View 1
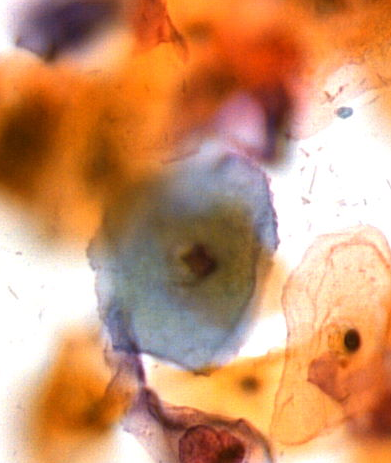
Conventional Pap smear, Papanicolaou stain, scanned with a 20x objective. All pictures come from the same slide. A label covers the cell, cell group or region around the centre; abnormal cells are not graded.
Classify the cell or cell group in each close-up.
No epithelial abnormality (NILM).
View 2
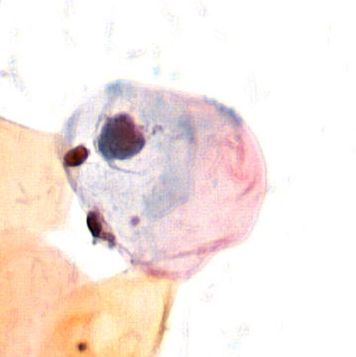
Read as abnormal epithelial cells.
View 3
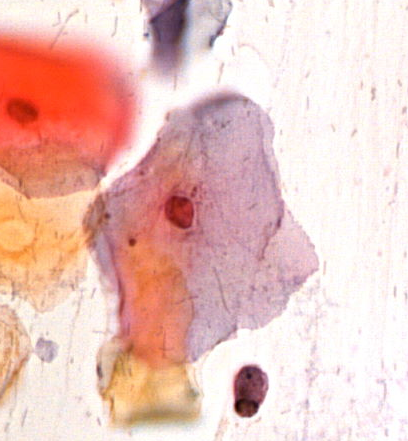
Read as no epithelial abnormality (NILM).
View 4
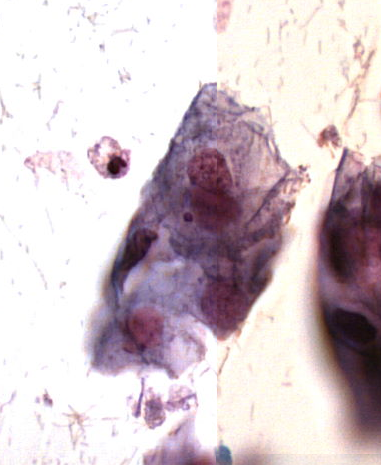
Seen here: abnormal epithelial cells.
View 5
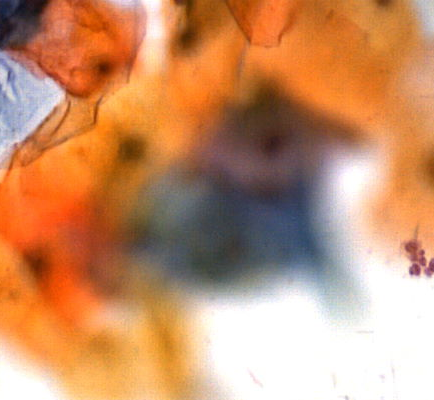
Classified as not suitable for evaluation.